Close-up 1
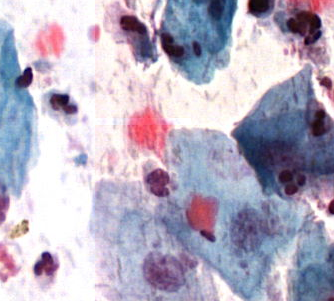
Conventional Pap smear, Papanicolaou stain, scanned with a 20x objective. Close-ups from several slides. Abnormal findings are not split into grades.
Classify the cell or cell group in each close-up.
Read as abnormal epithelial cells.
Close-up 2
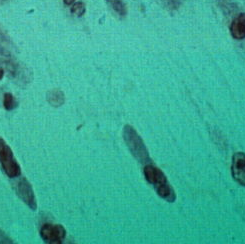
Read as normal cells (NILM).
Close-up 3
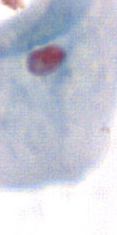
Classified as normal cells (NILM).
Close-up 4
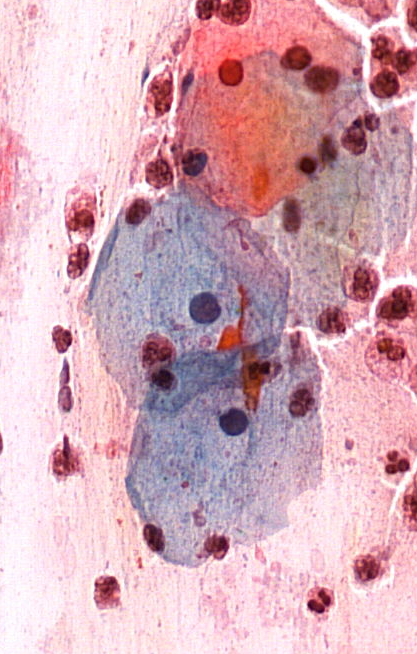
Normal cells (NILM).